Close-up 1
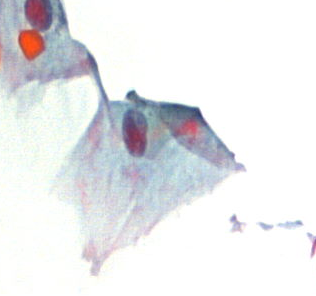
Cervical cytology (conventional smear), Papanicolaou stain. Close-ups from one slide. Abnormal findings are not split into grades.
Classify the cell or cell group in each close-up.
Classified as normal, NILM.
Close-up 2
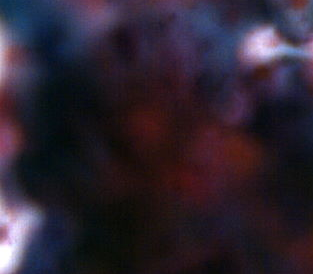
Unsuitable for assessment.
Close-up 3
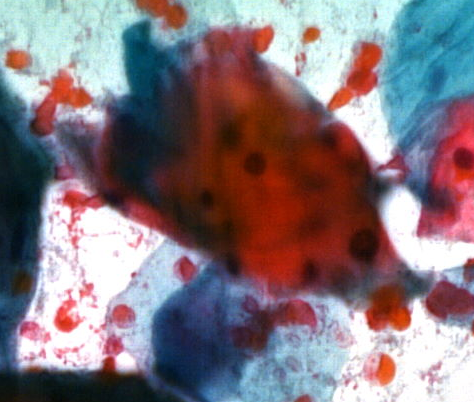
Normal, NILM.
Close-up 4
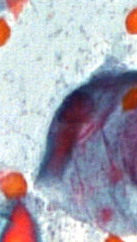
Classified as normal, NILM.
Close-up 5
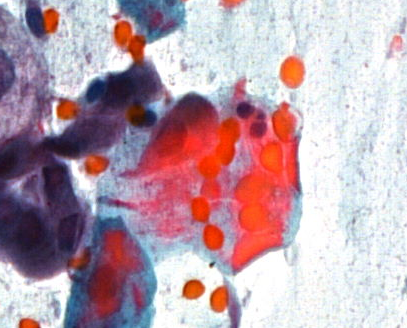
Classified as epithelial cell abnormality.
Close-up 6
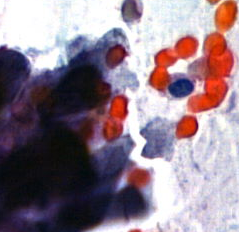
Epithelial cell abnormality.
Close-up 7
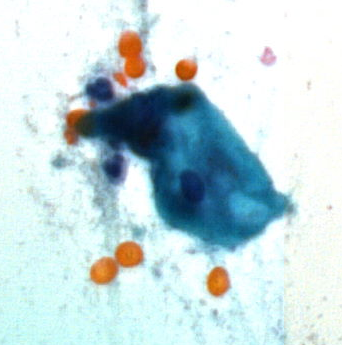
Classified as normal, NILM.
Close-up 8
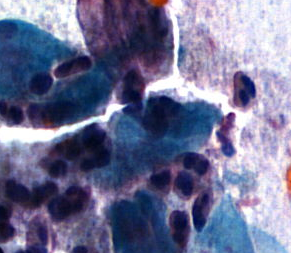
Interpretation: normal, NILM.